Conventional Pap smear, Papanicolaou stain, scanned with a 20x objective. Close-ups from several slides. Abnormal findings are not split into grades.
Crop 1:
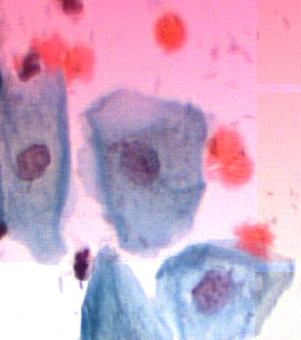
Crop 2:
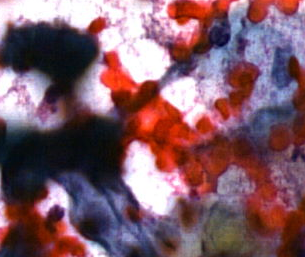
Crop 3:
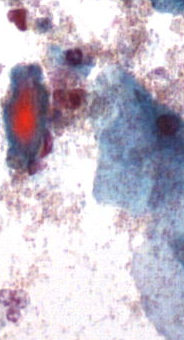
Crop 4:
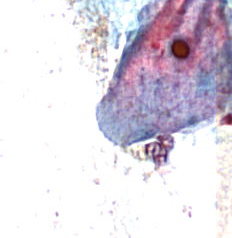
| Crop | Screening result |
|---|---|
| 1 | normal, NILM |
| 2 | normal, NILM |
| 3 | unsuitable for assessment |
| 4 | normal, NILM |